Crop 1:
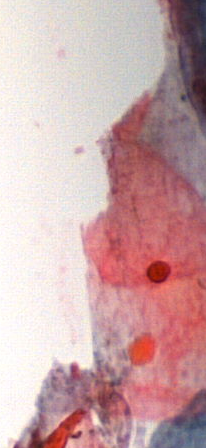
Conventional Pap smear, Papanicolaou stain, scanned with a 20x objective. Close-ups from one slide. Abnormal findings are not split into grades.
Seen here: normal cells (NILM).
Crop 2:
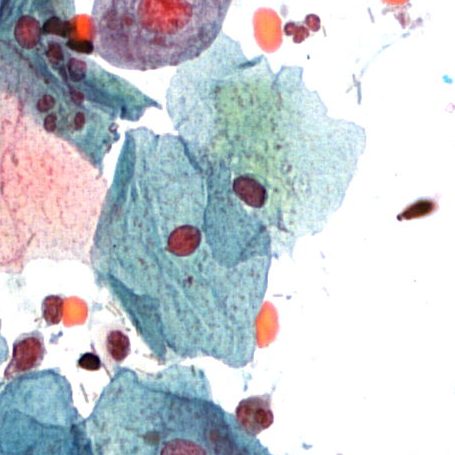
Read as normal cells (NILM).
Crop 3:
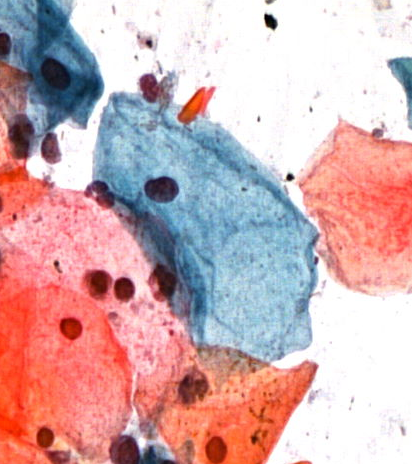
Seen here: normal cells (NILM).
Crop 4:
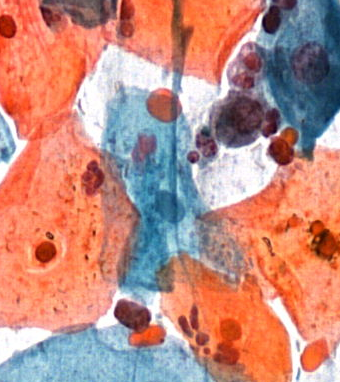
Interpretation: normal cells (NILM).
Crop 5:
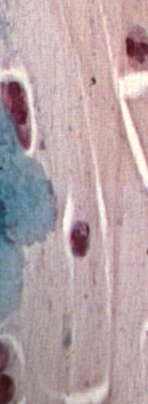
Seen here: unsuitable for assessment.
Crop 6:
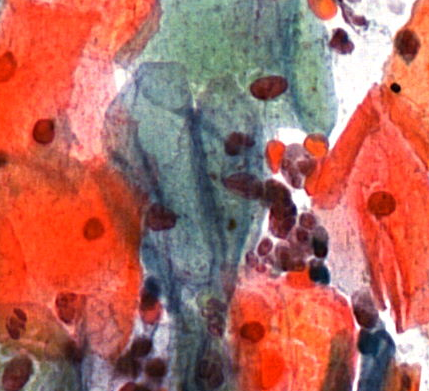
Normal cells (NILM).